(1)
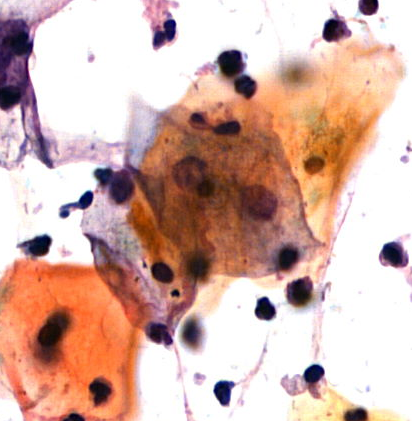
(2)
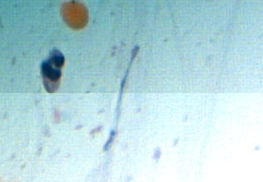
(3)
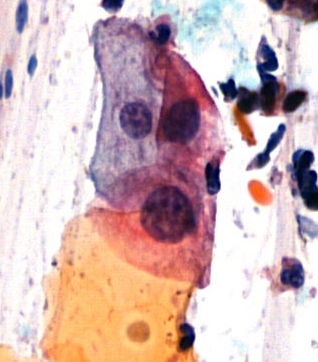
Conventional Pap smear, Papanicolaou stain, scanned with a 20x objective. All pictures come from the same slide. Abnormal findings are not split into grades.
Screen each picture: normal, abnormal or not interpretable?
Image 1: normal, NILM
Image 2: not suitable for evaluation
Image 3: abnormal epithelial cells